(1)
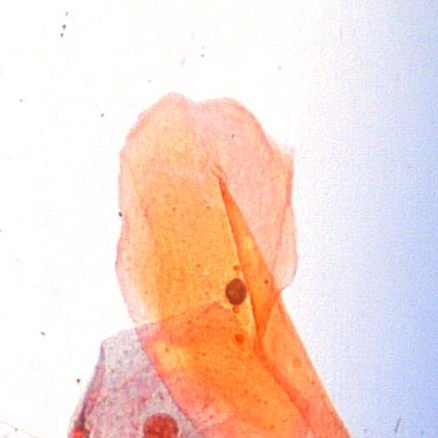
Conventional Pap smear, Papanicolaou stain, scanned with a 20x objective.
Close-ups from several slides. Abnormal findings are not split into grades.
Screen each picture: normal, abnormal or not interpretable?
Read as no epithelial abnormality (NILM).
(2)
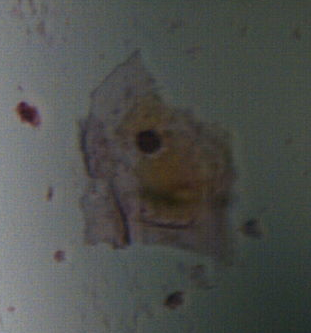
Interpretation: no epithelial abnormality (NILM).
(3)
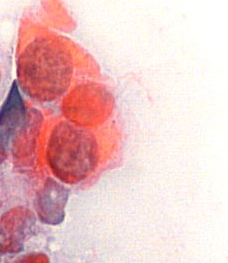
Read as epithelial cell abnormality.
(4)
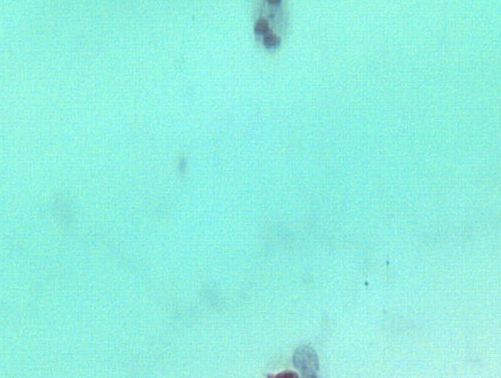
Read as not suitable for evaluation.
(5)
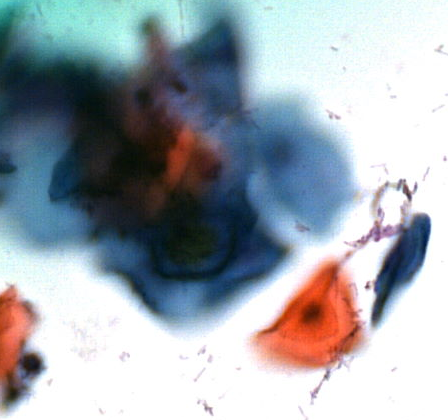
Classified as not suitable for evaluation.
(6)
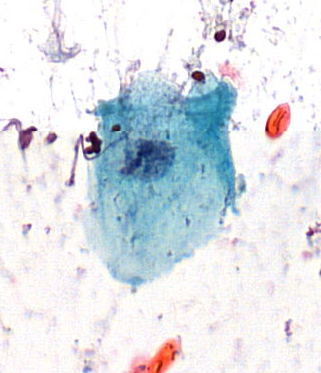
Read as not suitable for evaluation.